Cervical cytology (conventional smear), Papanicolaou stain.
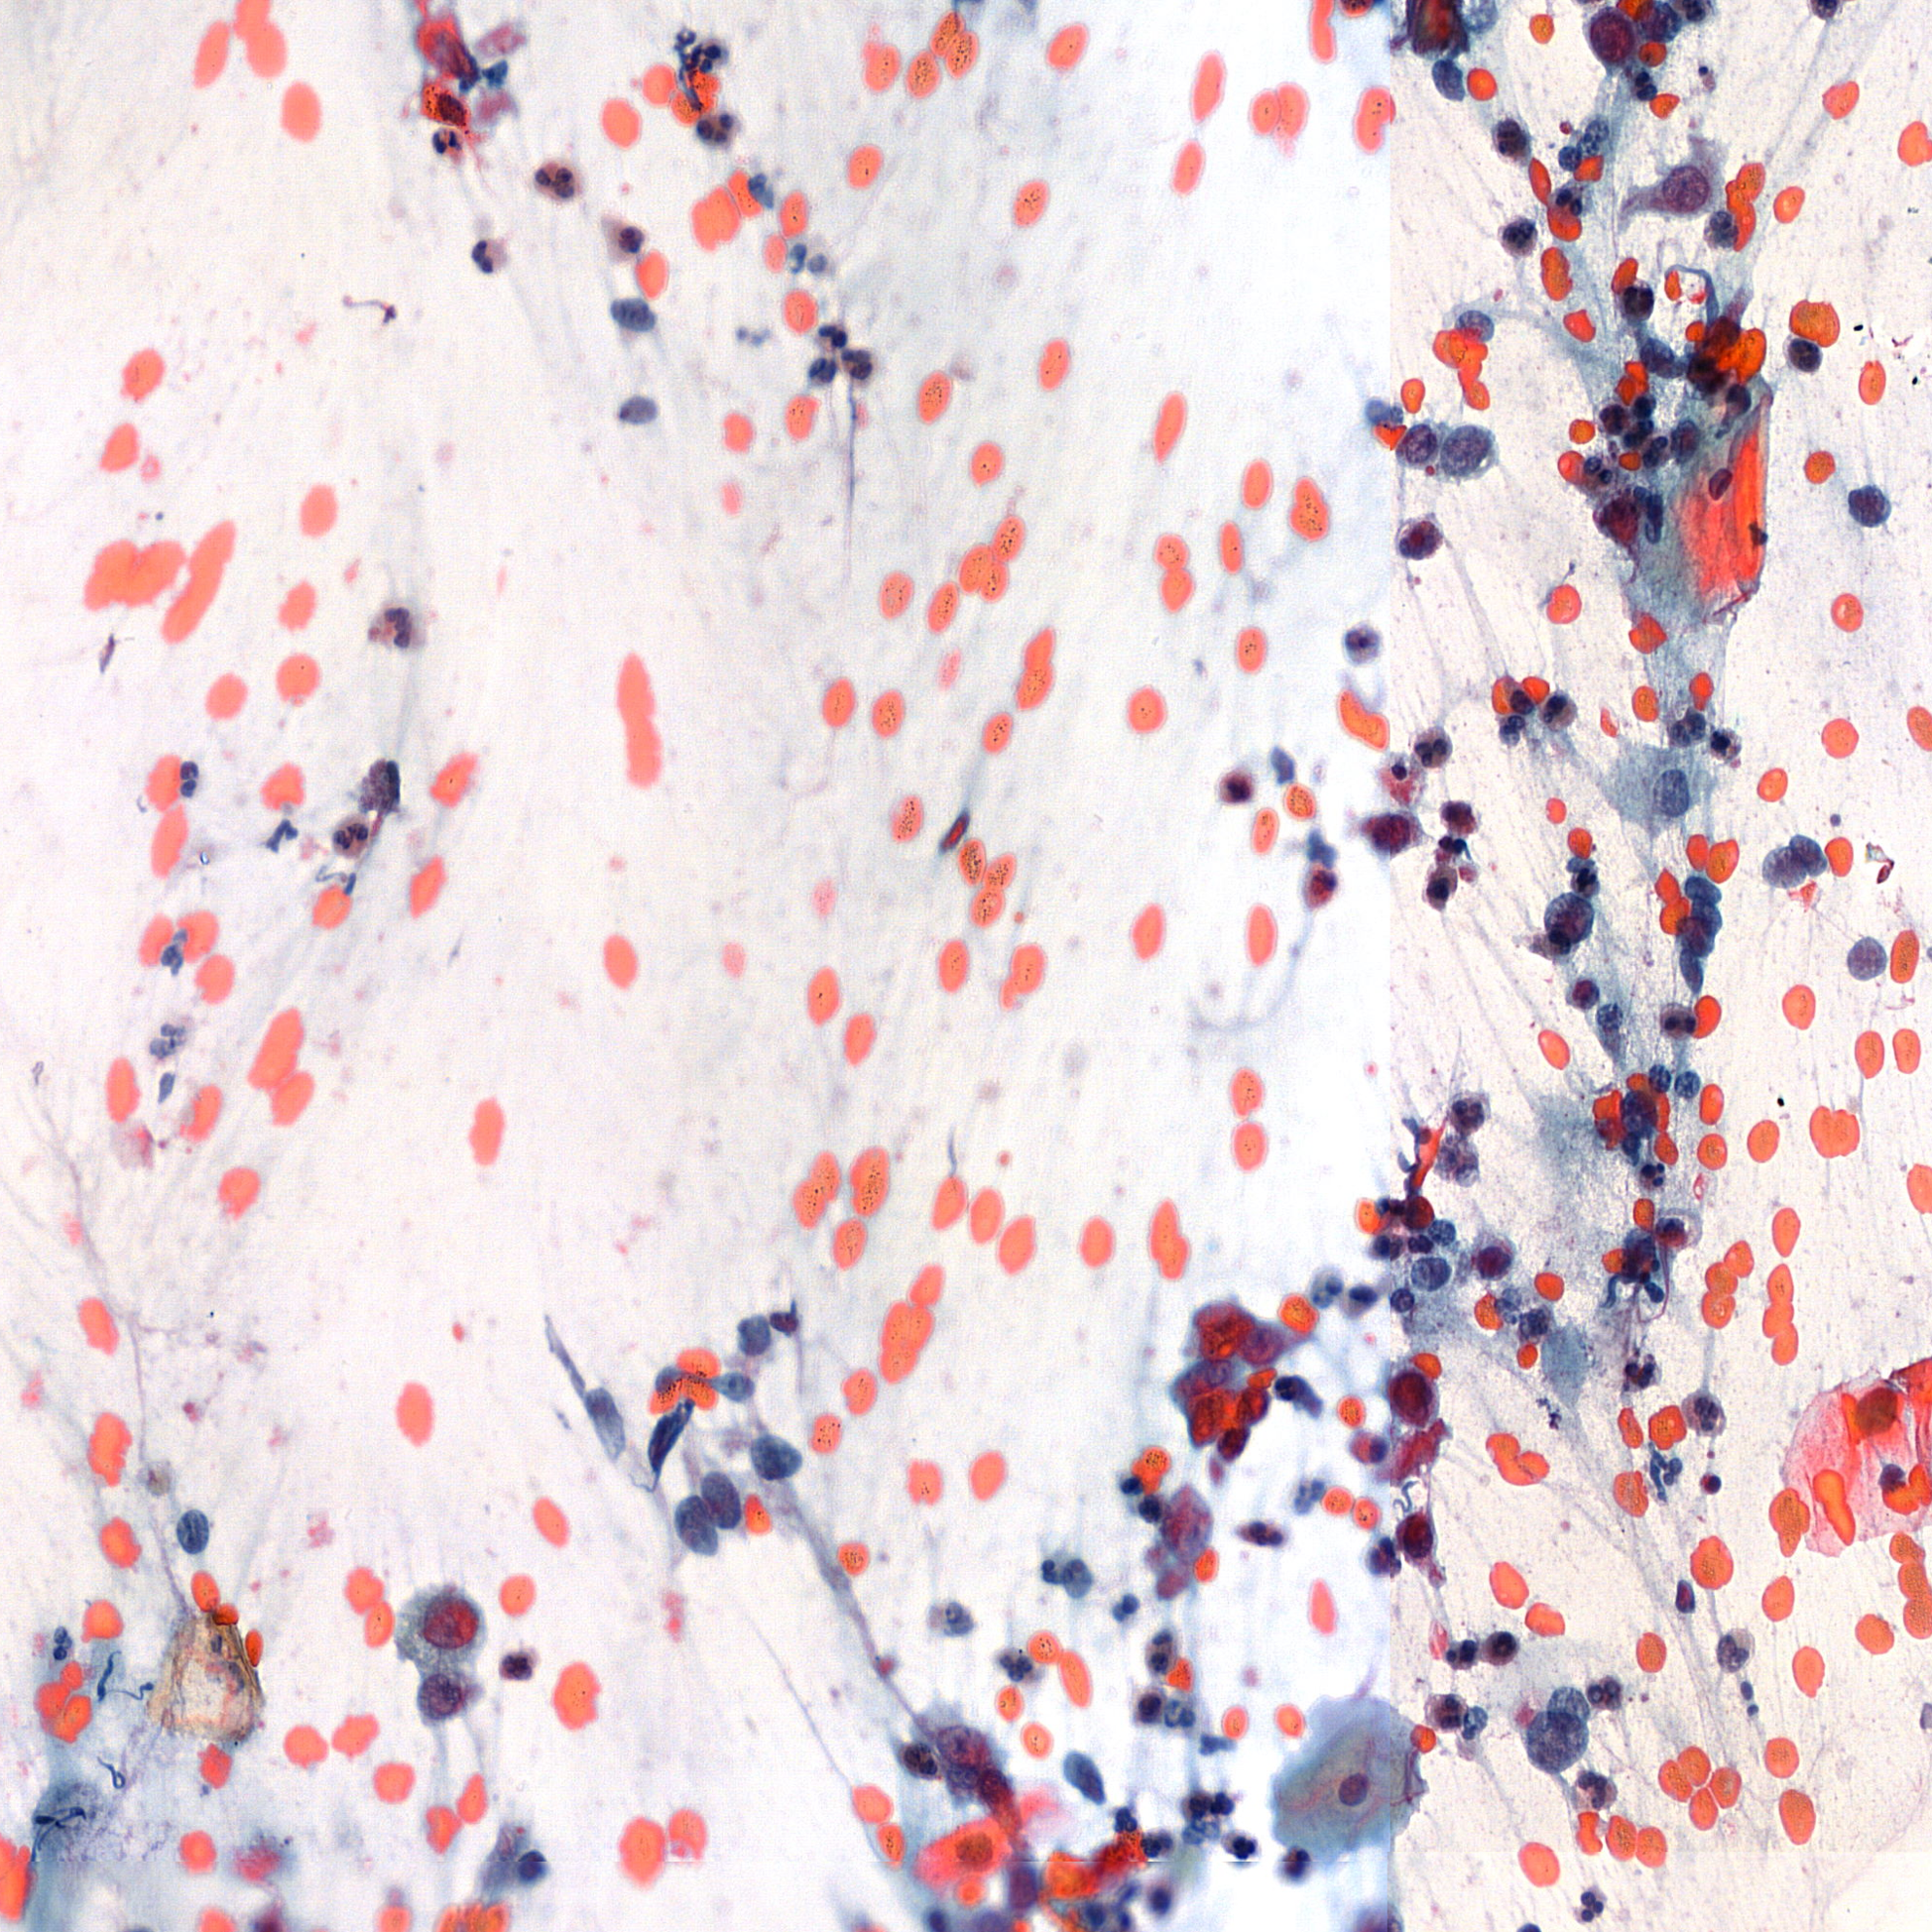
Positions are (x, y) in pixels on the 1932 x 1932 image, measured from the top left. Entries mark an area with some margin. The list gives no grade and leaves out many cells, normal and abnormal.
1. Abnormal cells (epithelial cell abnormality): (1663, 12)
2. Negative for intraepithelial lesion or malignancy (NILM): (1728, 502)
3. Abnormal cells (epithelial cell abnormality): (1861, 1459)
4. Negative for intraepithelial lesion or malignancy (NILM): (1343, 1777)